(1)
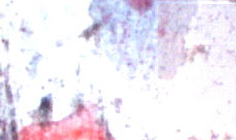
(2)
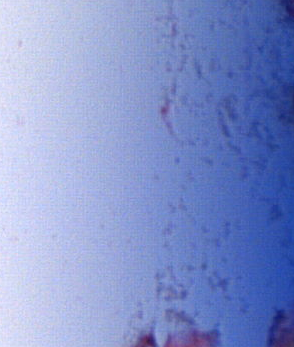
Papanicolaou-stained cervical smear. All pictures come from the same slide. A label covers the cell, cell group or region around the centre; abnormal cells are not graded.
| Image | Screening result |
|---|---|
| 1 | unsuitable for assessment |
| 2 | unsuitable for assessment |